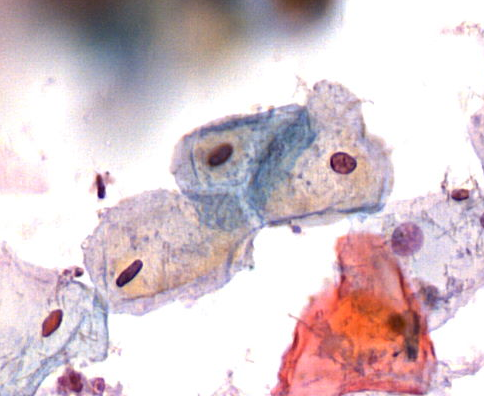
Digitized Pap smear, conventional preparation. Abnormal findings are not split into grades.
Screening result: negative for intraepithelial lesion or malignancy (NILM)